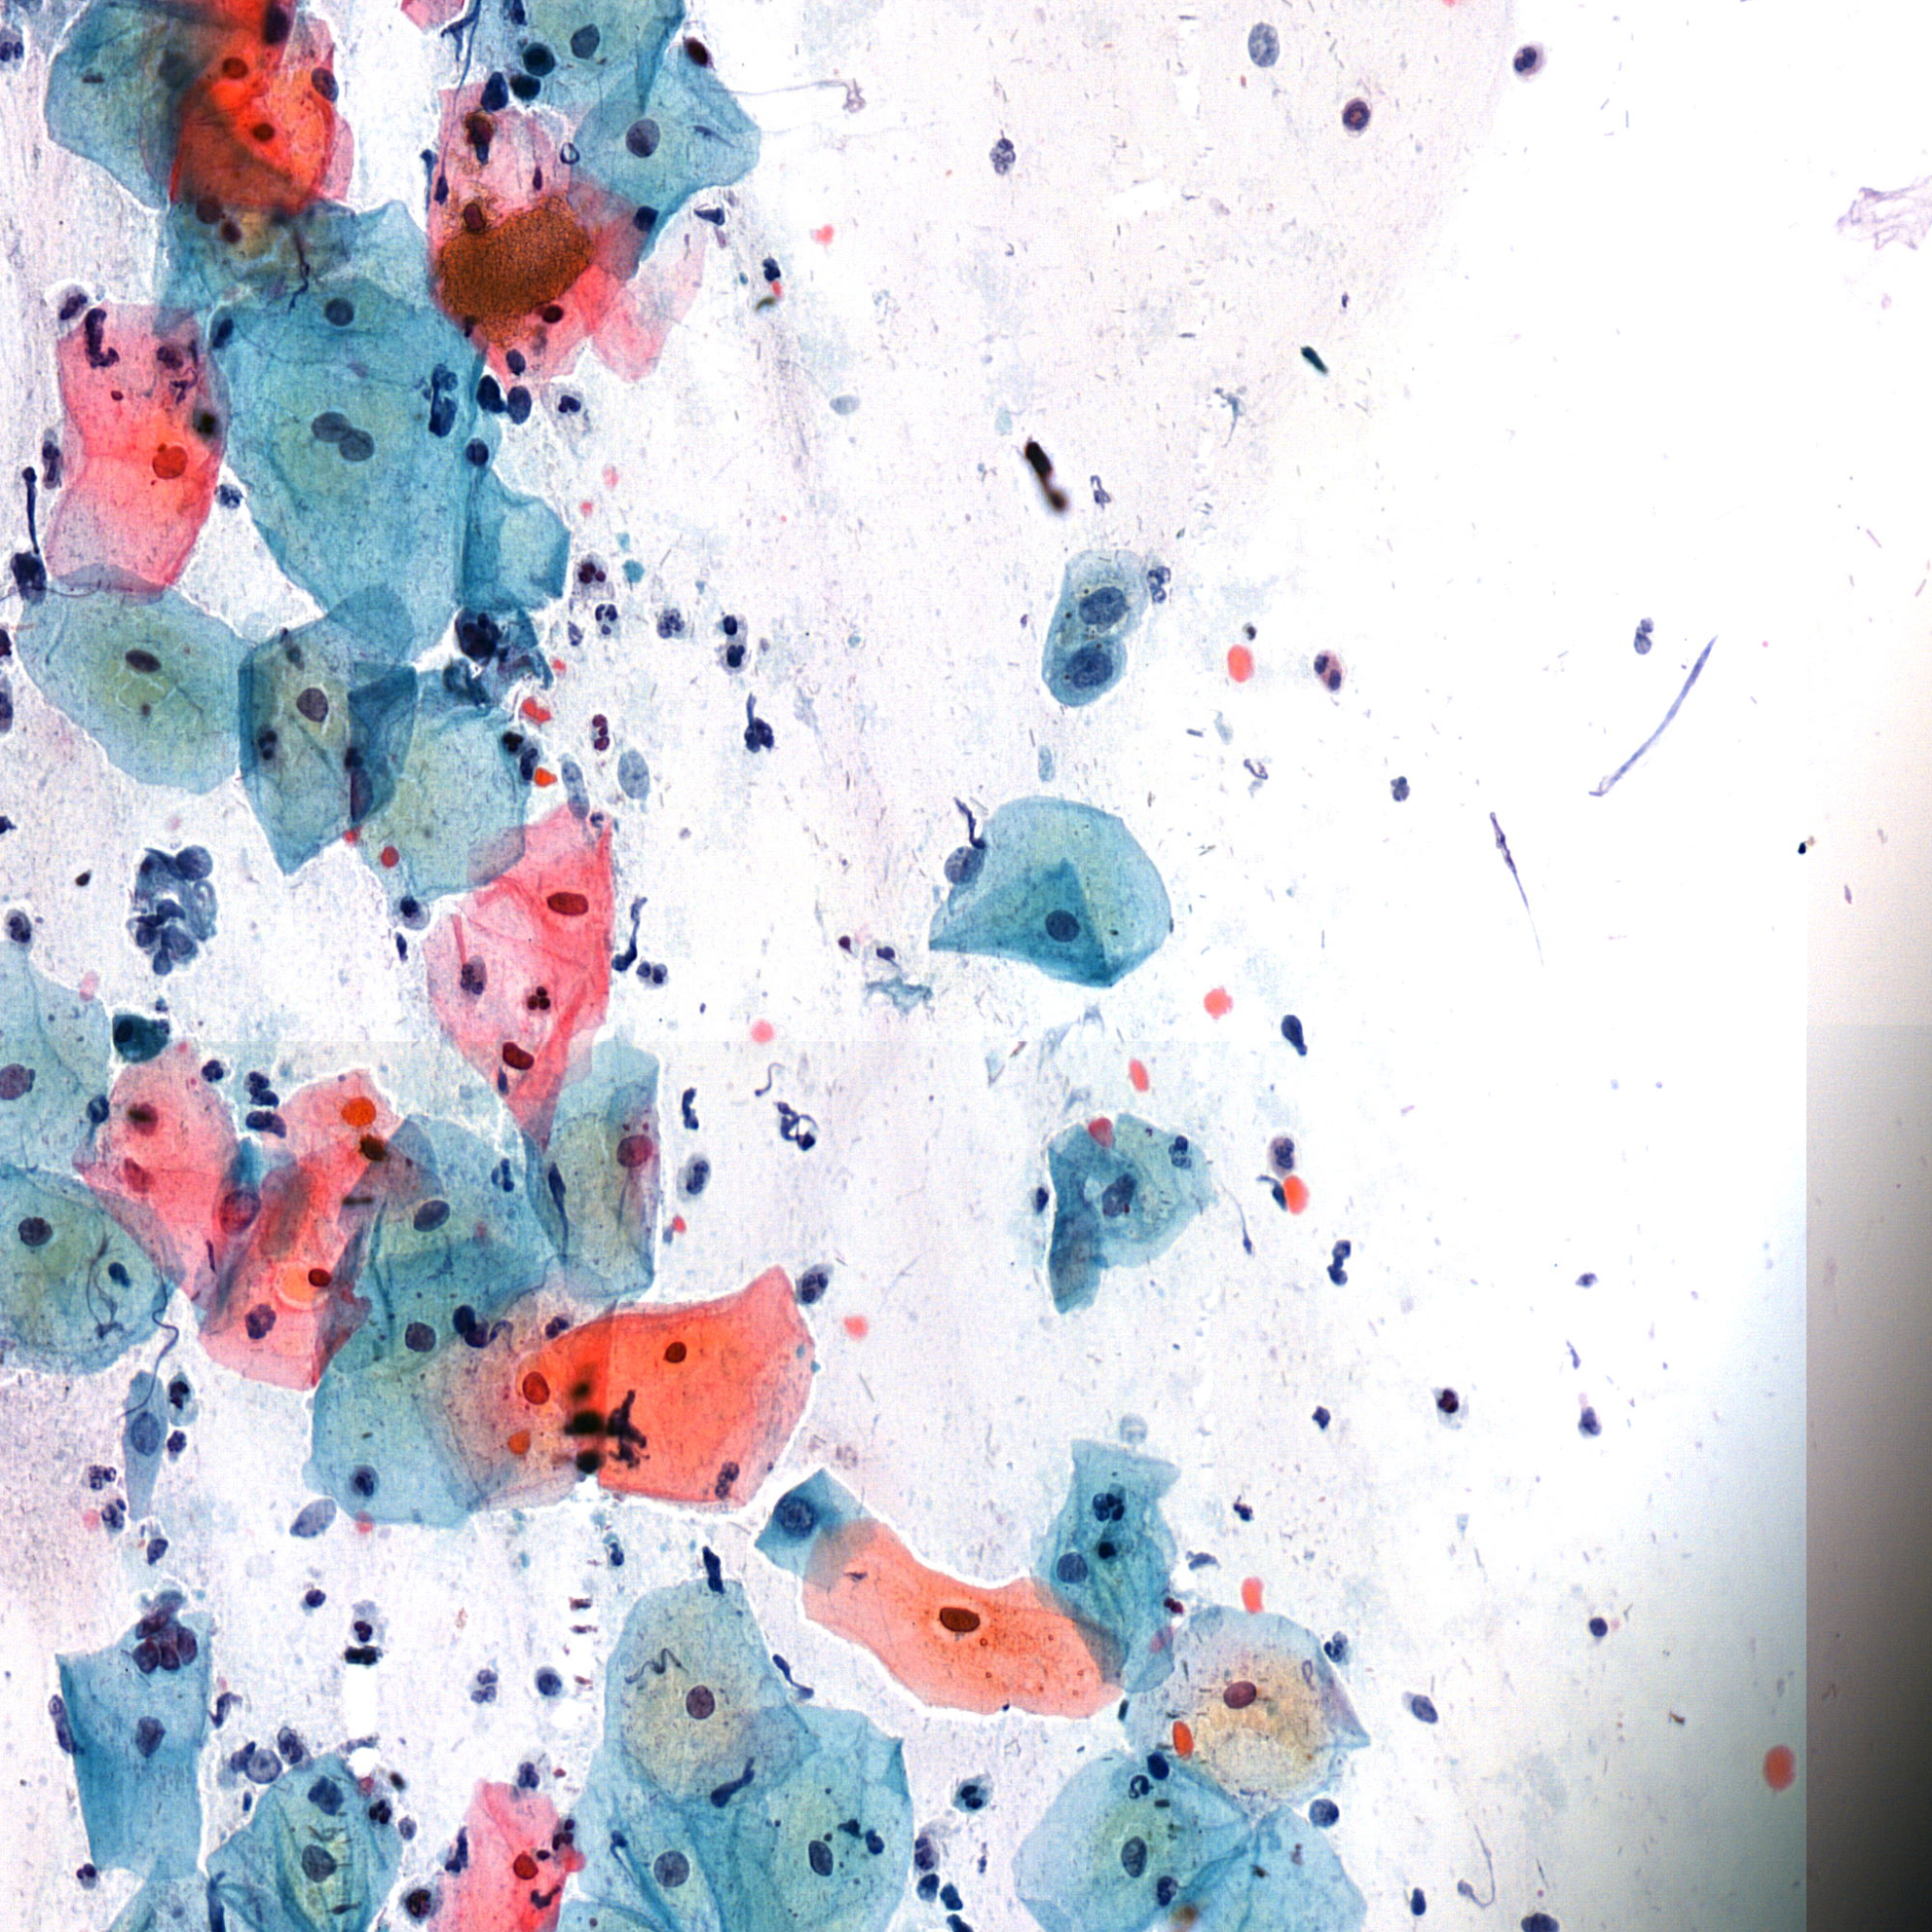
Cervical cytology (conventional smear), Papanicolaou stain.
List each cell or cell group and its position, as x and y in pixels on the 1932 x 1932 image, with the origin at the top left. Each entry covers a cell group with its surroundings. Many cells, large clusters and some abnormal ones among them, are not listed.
Normal cells (NILM): x=1055, y=892; x=192, y=1159; x=1132, y=1209; x=756, y=1426; x=842, y=1565; x=141, y=1731